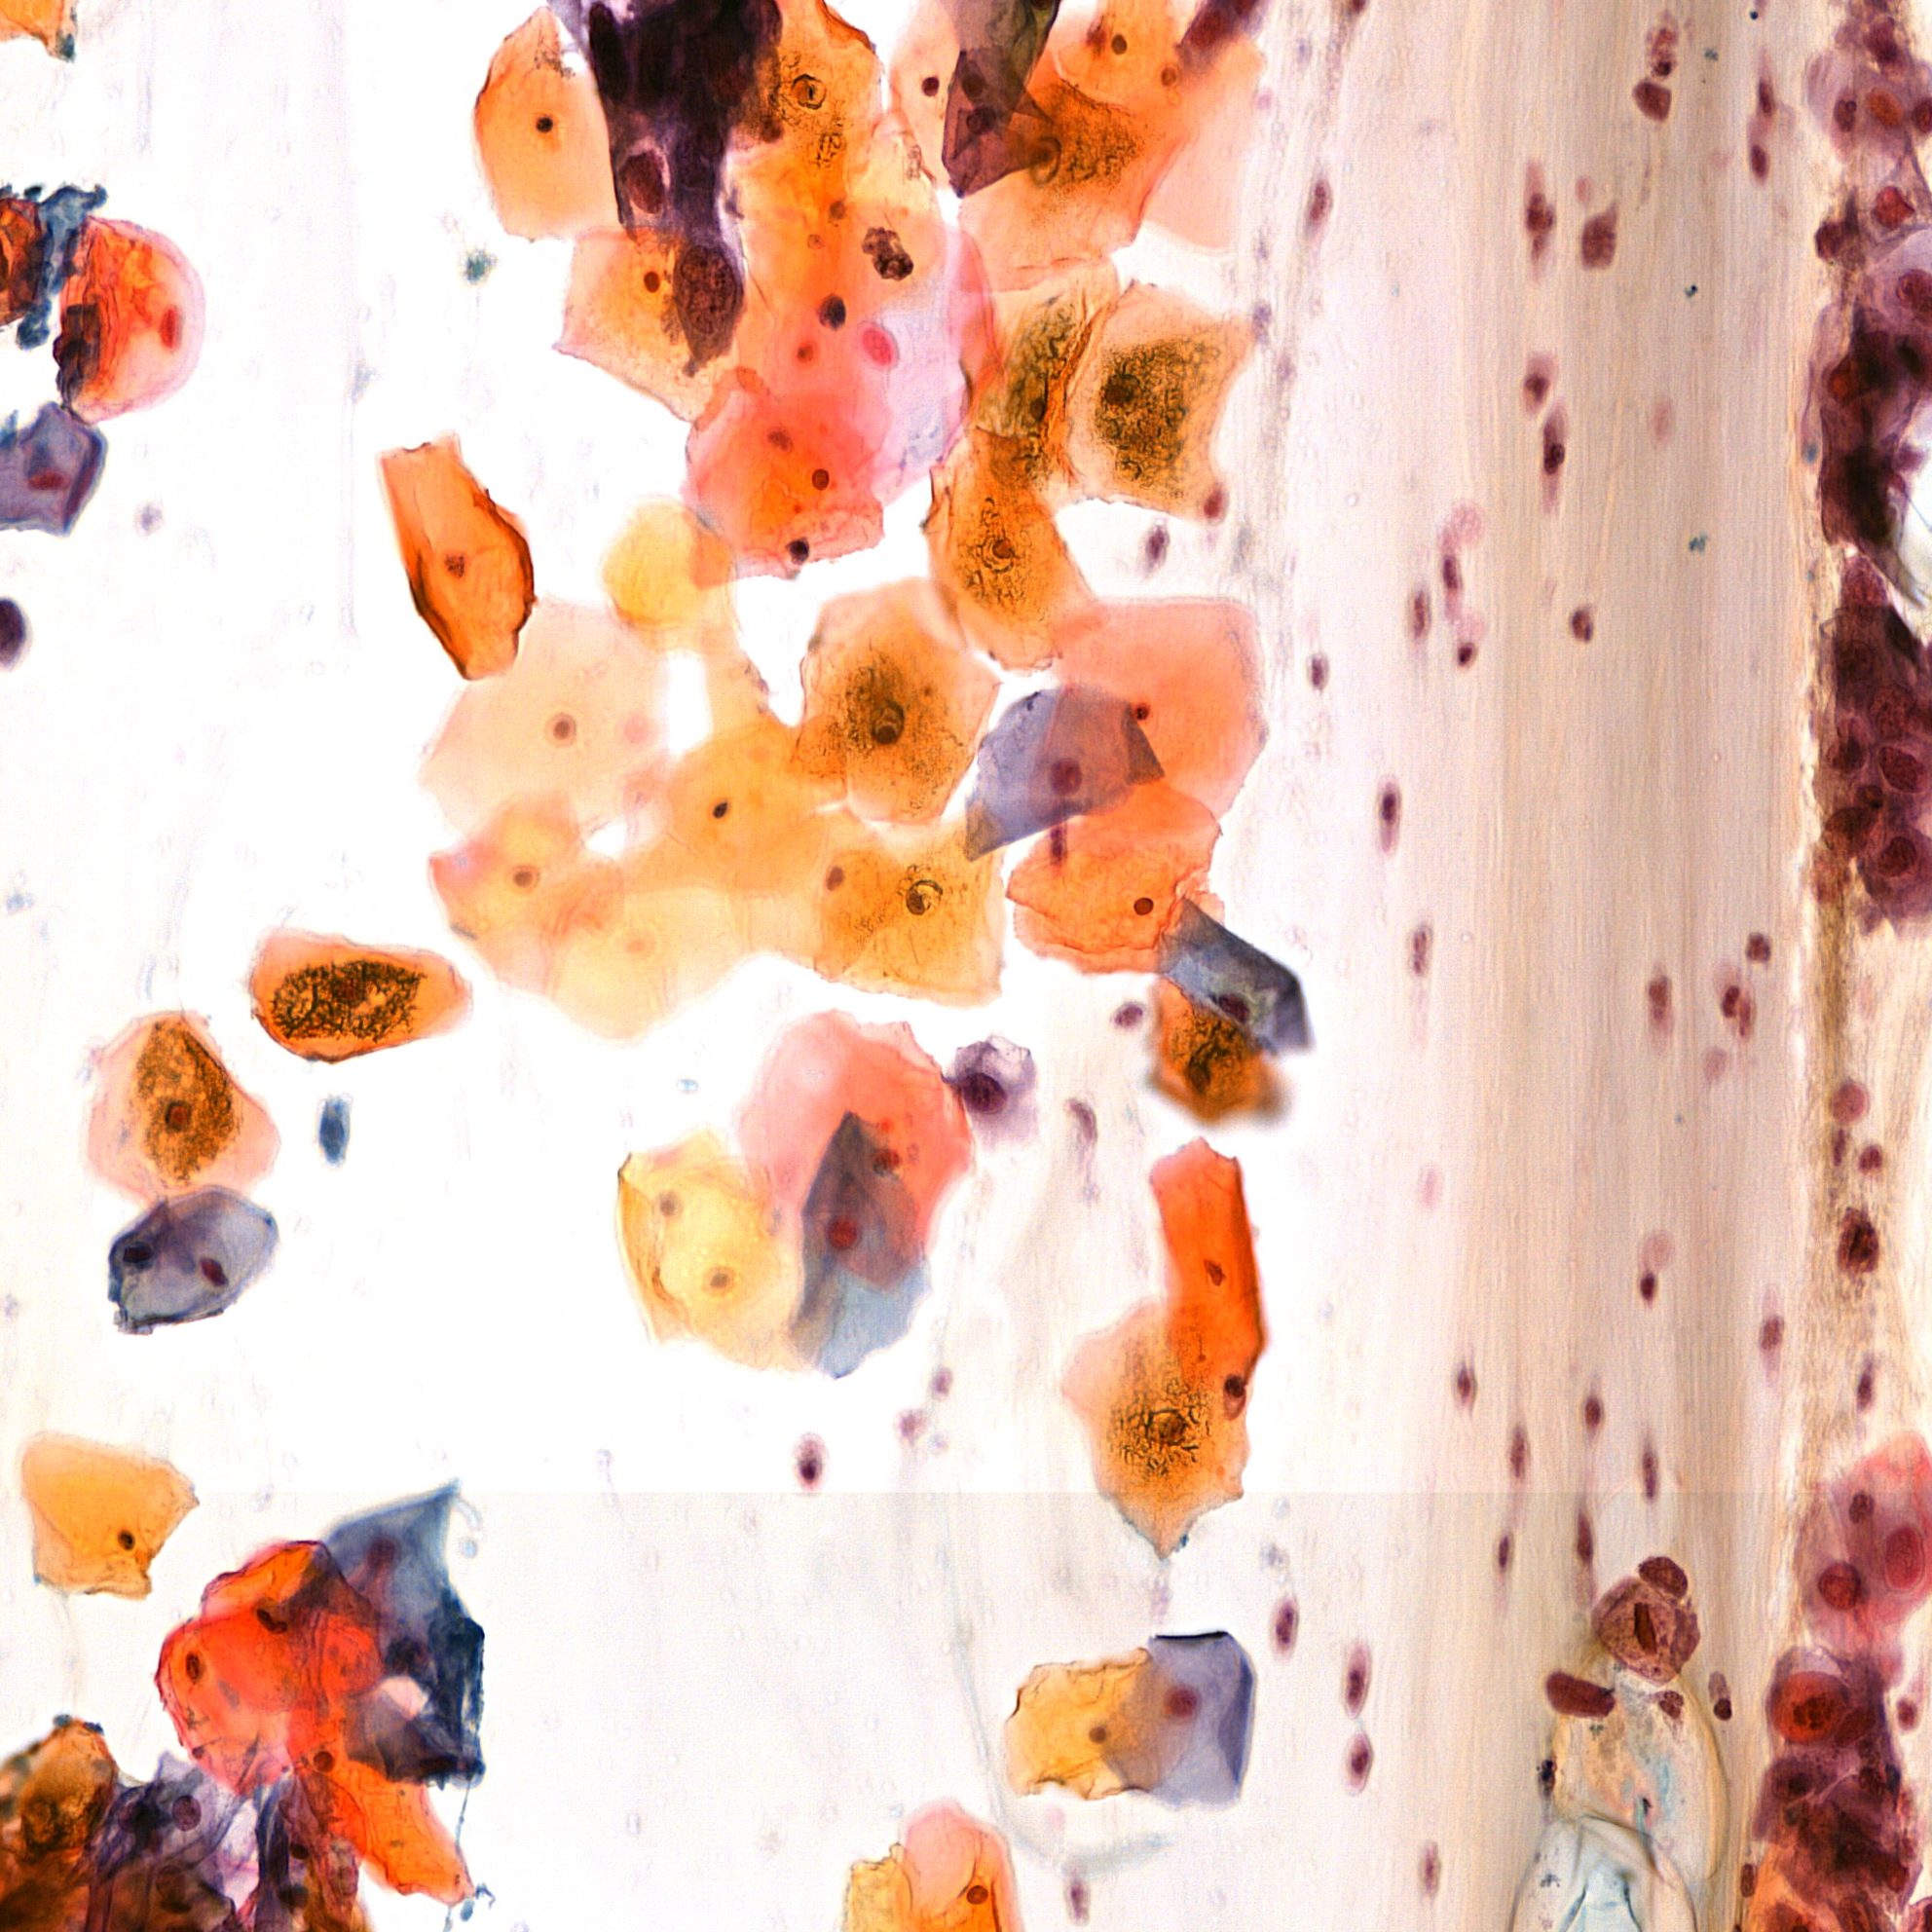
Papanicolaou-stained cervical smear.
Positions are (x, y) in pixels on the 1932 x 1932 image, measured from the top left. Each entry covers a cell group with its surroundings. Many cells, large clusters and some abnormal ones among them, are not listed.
- (1003, 51): normal, NILM
- (1919, 56): normal, NILM
- (47, 469): normal, NILM
- (1060, 769): normal, NILM
- (1233, 991): normal, NILM
- (193, 1256): normal, NILM
- (1871, 1558): abnormal cells (epithelial cell abnormality)
- (1181, 1716): normal, NILM